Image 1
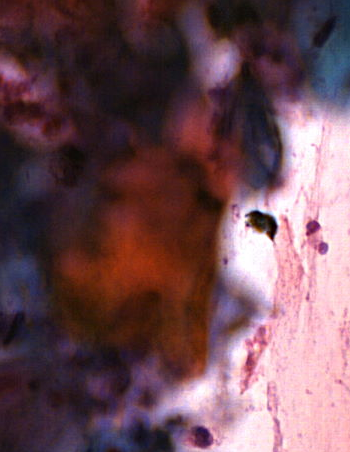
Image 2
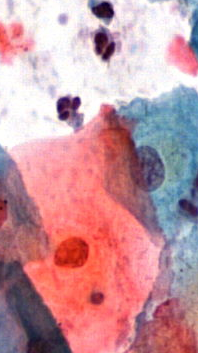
Conventional Pap smear, Papanicolaou stain, scanned with a 20x objective.
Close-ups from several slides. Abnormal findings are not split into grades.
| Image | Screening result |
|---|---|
| 1 | unsuitable for assessment |
| 2 | normal cells (NILM) |